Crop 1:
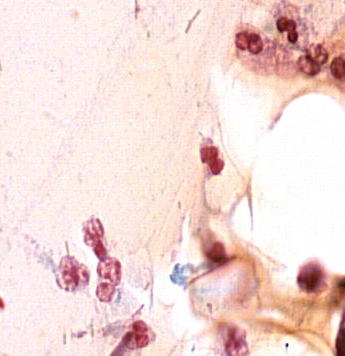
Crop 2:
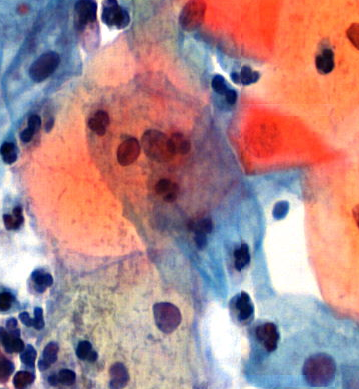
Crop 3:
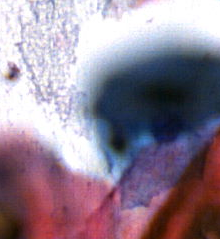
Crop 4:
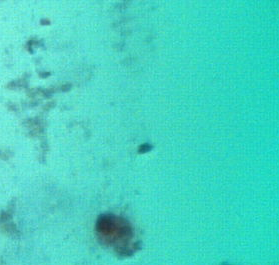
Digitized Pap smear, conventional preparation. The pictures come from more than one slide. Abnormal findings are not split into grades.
{"crop_1": "abnormal cells (epithelial cell abnormality)", "crop_2": "normal cells (NILM)", "crop_3": "not interpretable", "crop_4": "not interpretable"}